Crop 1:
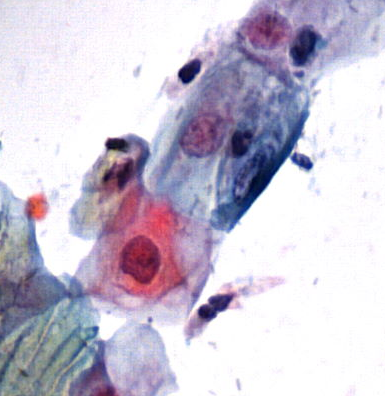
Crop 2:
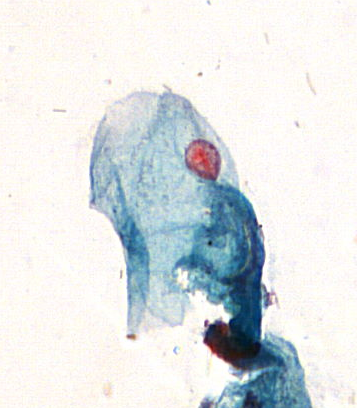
Digitized Pap smear, conventional preparation.
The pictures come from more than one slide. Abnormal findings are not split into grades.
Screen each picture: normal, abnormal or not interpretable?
Crop 1: epithelial cell abnormality
Crop 2: normal cells (NILM)